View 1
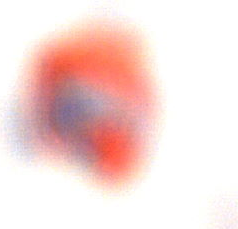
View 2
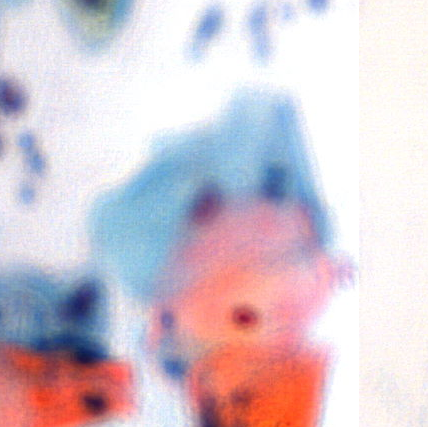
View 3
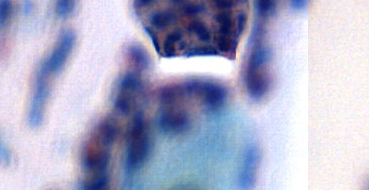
Papanicolaou-stained cervical smear.
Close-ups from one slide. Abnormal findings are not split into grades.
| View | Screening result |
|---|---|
| 1 | unsuitable for assessment |
| 2 | unsuitable for assessment |
| 3 | unsuitable for assessment |